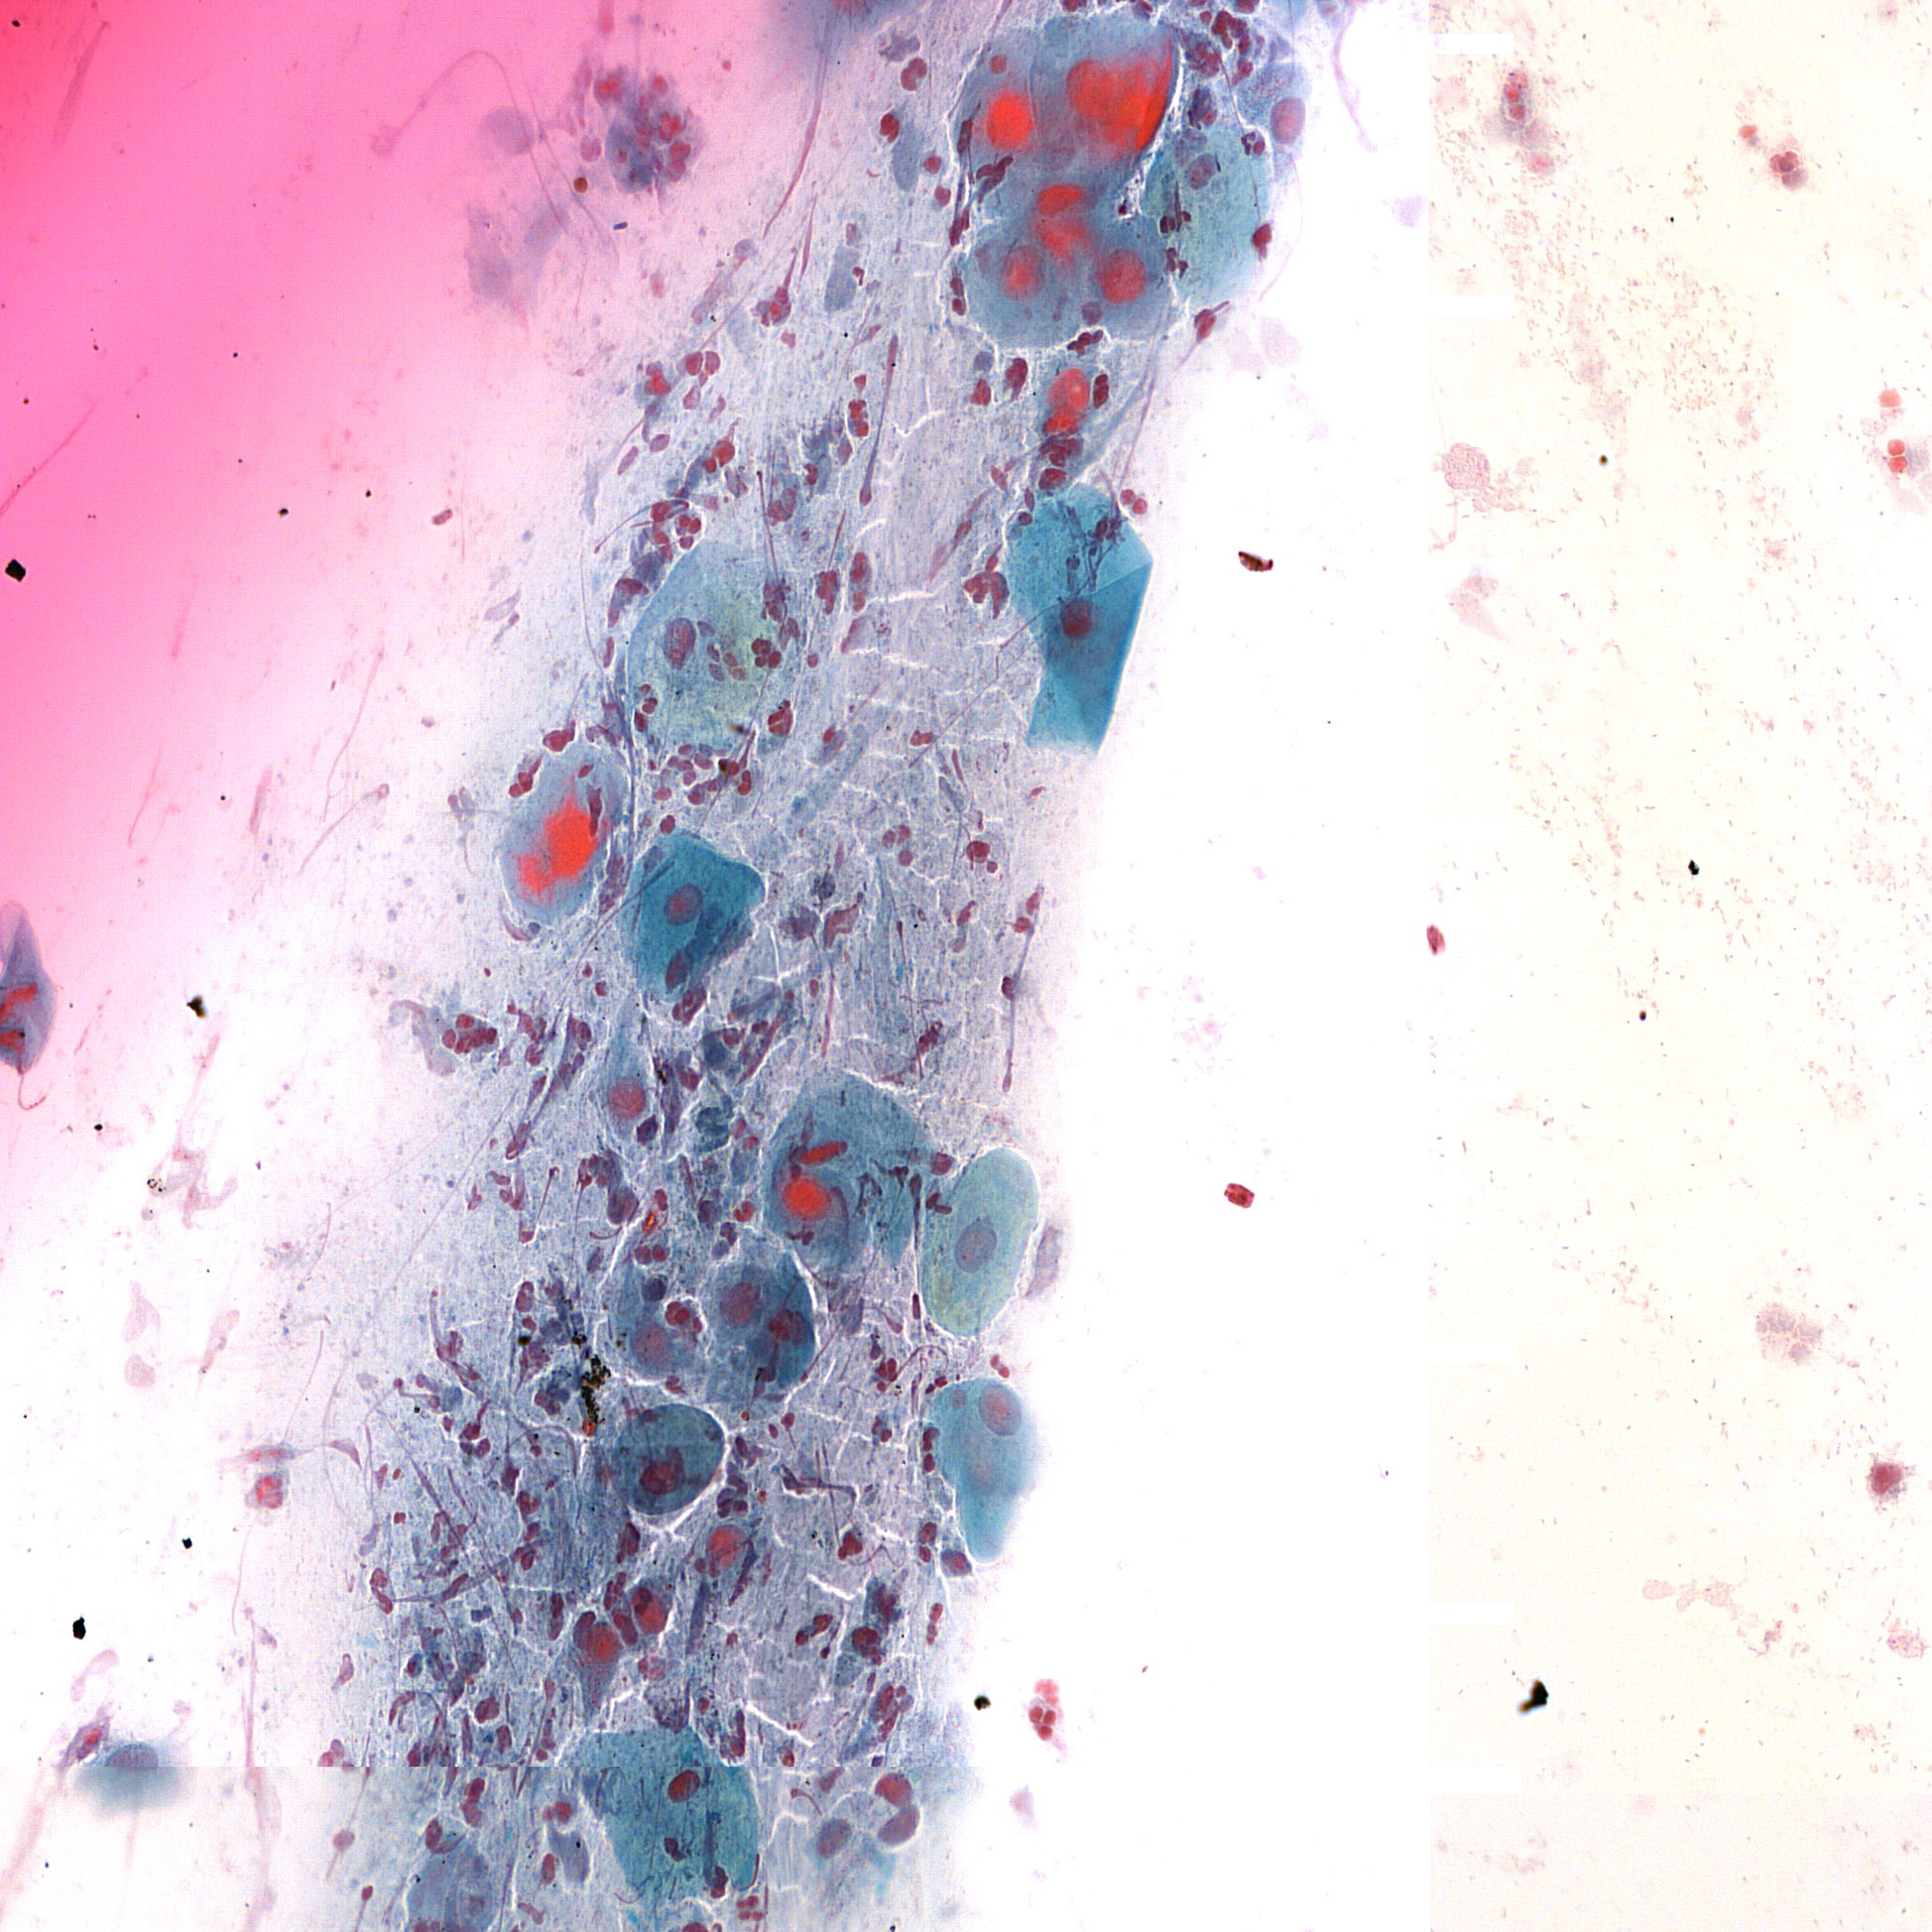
Papanicolaou-stained cervical smear.
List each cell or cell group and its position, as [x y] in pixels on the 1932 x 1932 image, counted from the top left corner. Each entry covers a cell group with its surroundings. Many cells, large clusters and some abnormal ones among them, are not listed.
No epithelial abnormality (NILM) at [1074 617]
No epithelial abnormality (NILM) at [685 630]
No epithelial abnormality (NILM) at [670 1812]